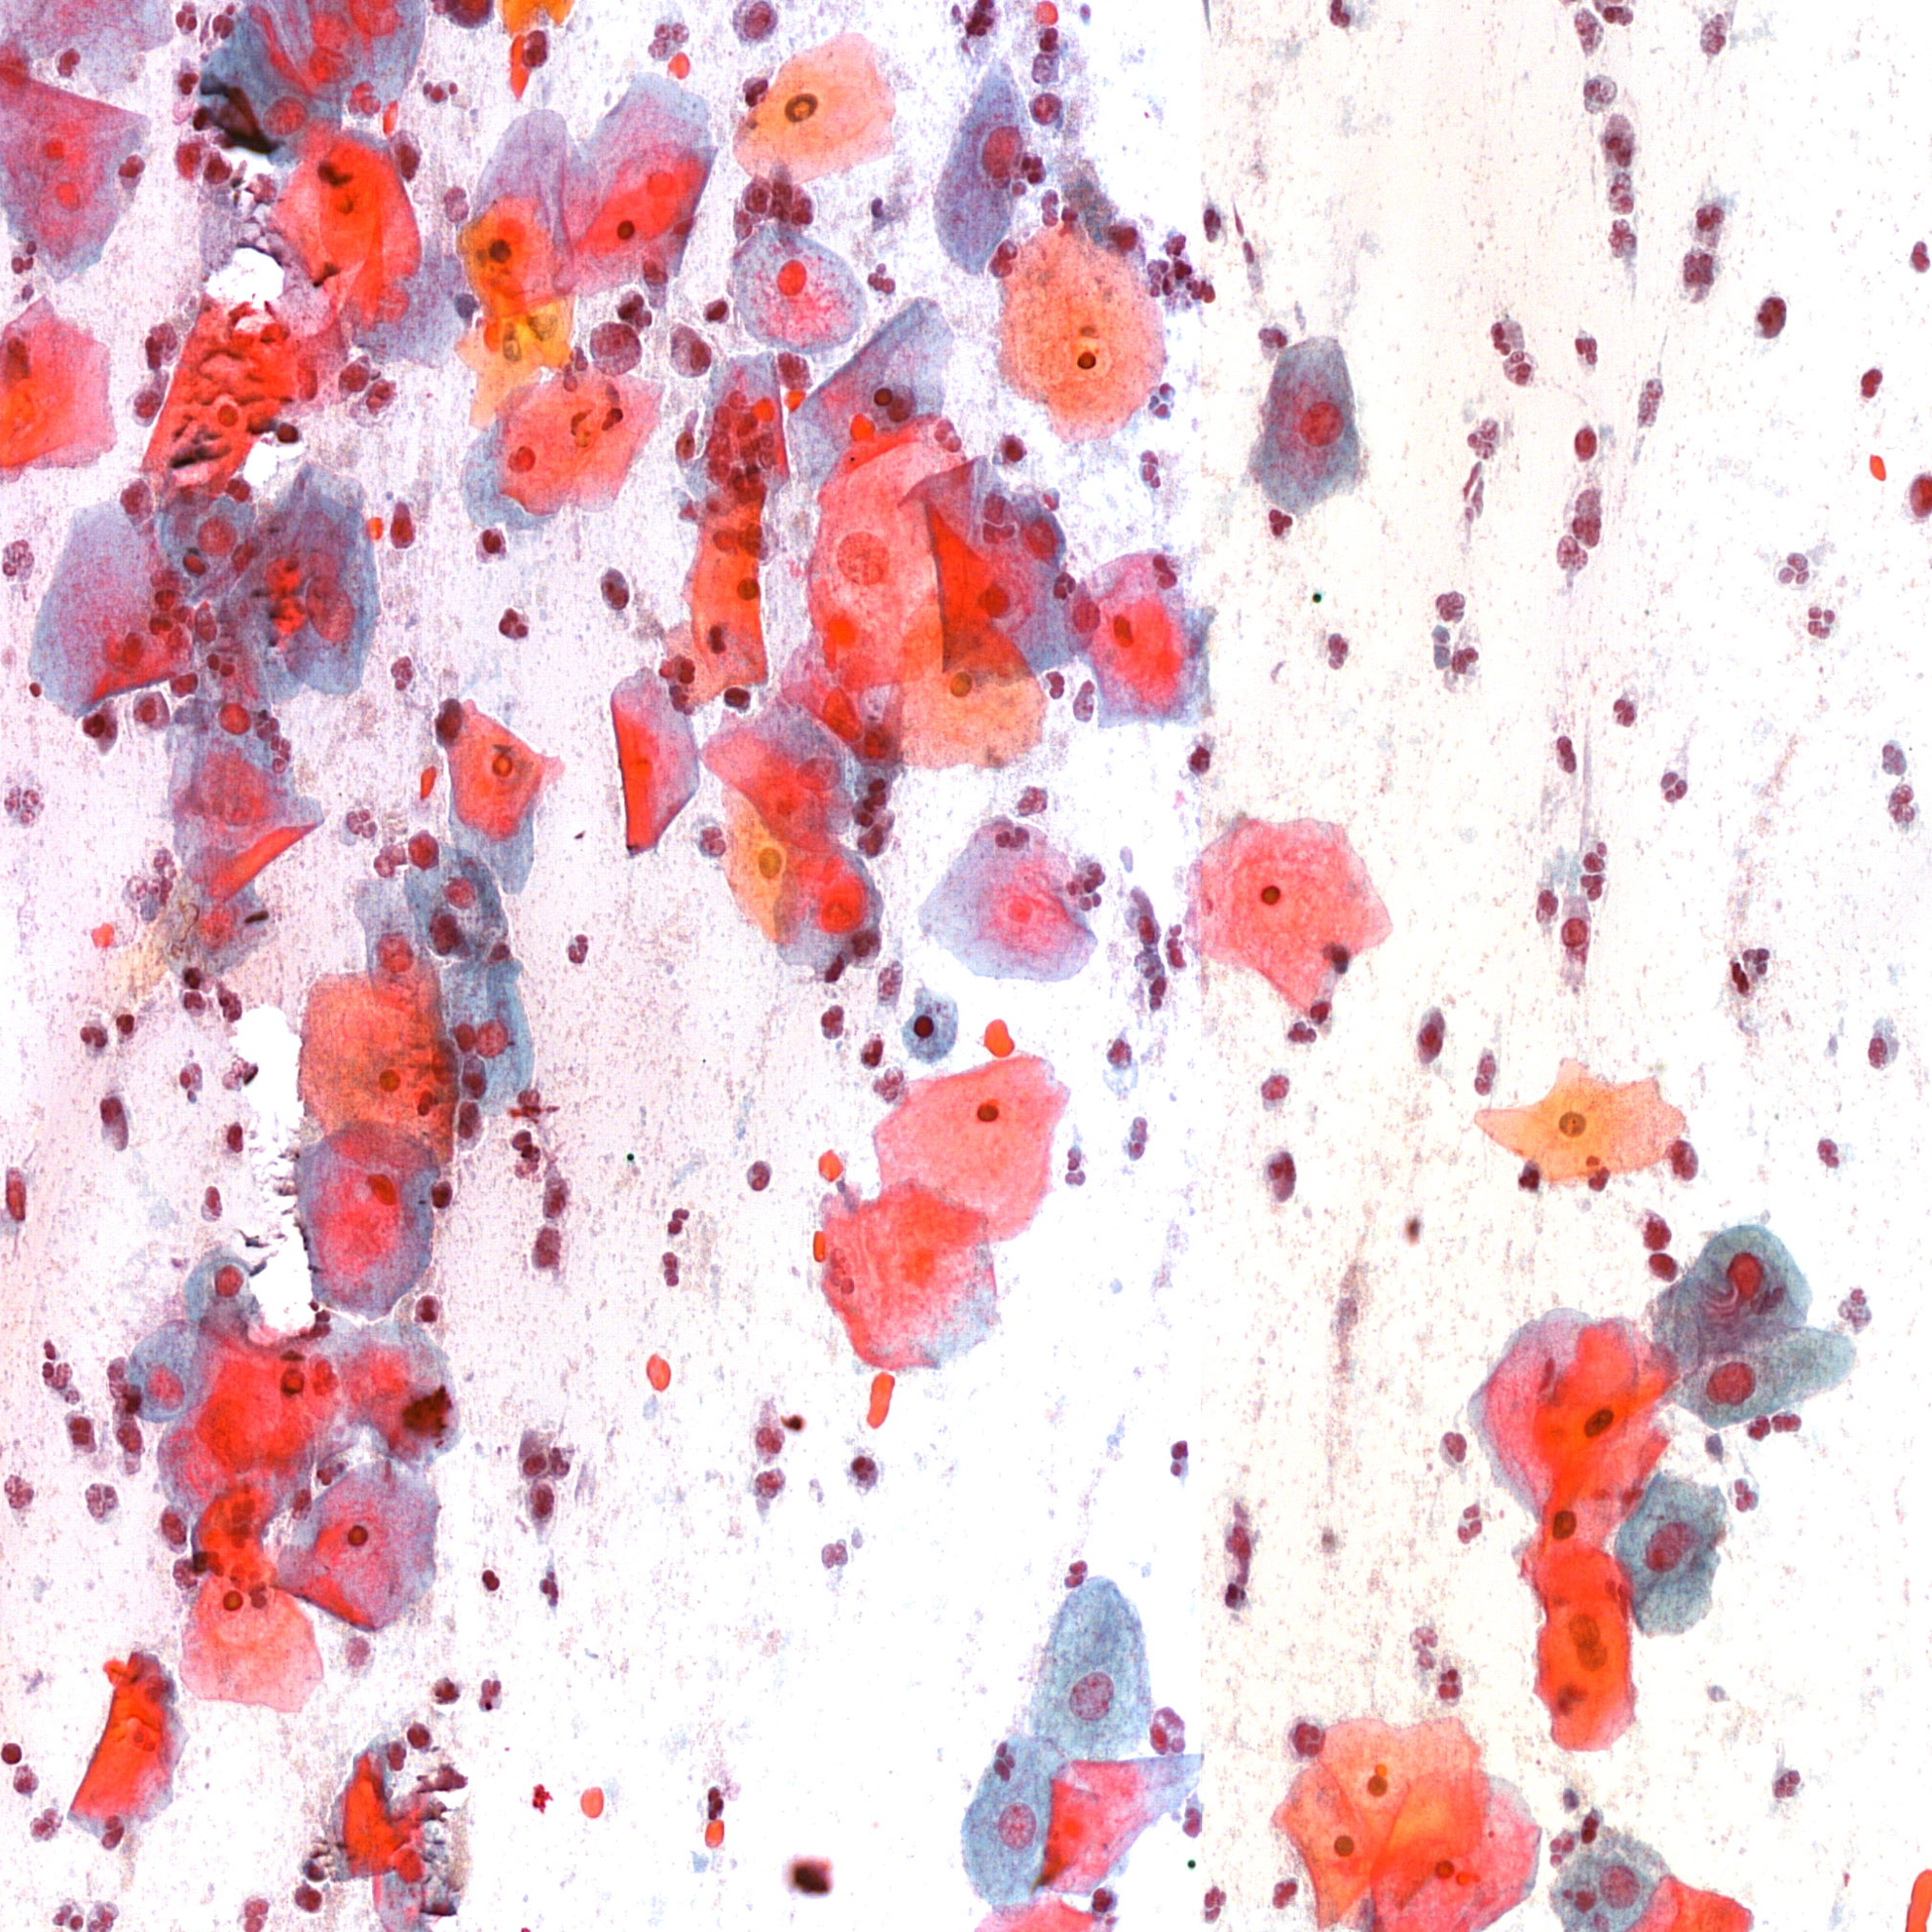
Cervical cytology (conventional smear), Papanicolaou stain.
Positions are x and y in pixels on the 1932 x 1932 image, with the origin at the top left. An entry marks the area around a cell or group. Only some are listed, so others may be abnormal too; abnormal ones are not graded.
Abnormal epithelial cells: x=1760, y=1332
Normal cells (NILM): x=795, y=300; x=1085, y=316; x=1310, y=431; x=1139, y=643; x=503, y=785; x=800, y=853; x=1287, y=928; x=1598, y=1137; x=390, y=1142; x=942, y=1204; x=1096, y=1619; x=1410, y=1812